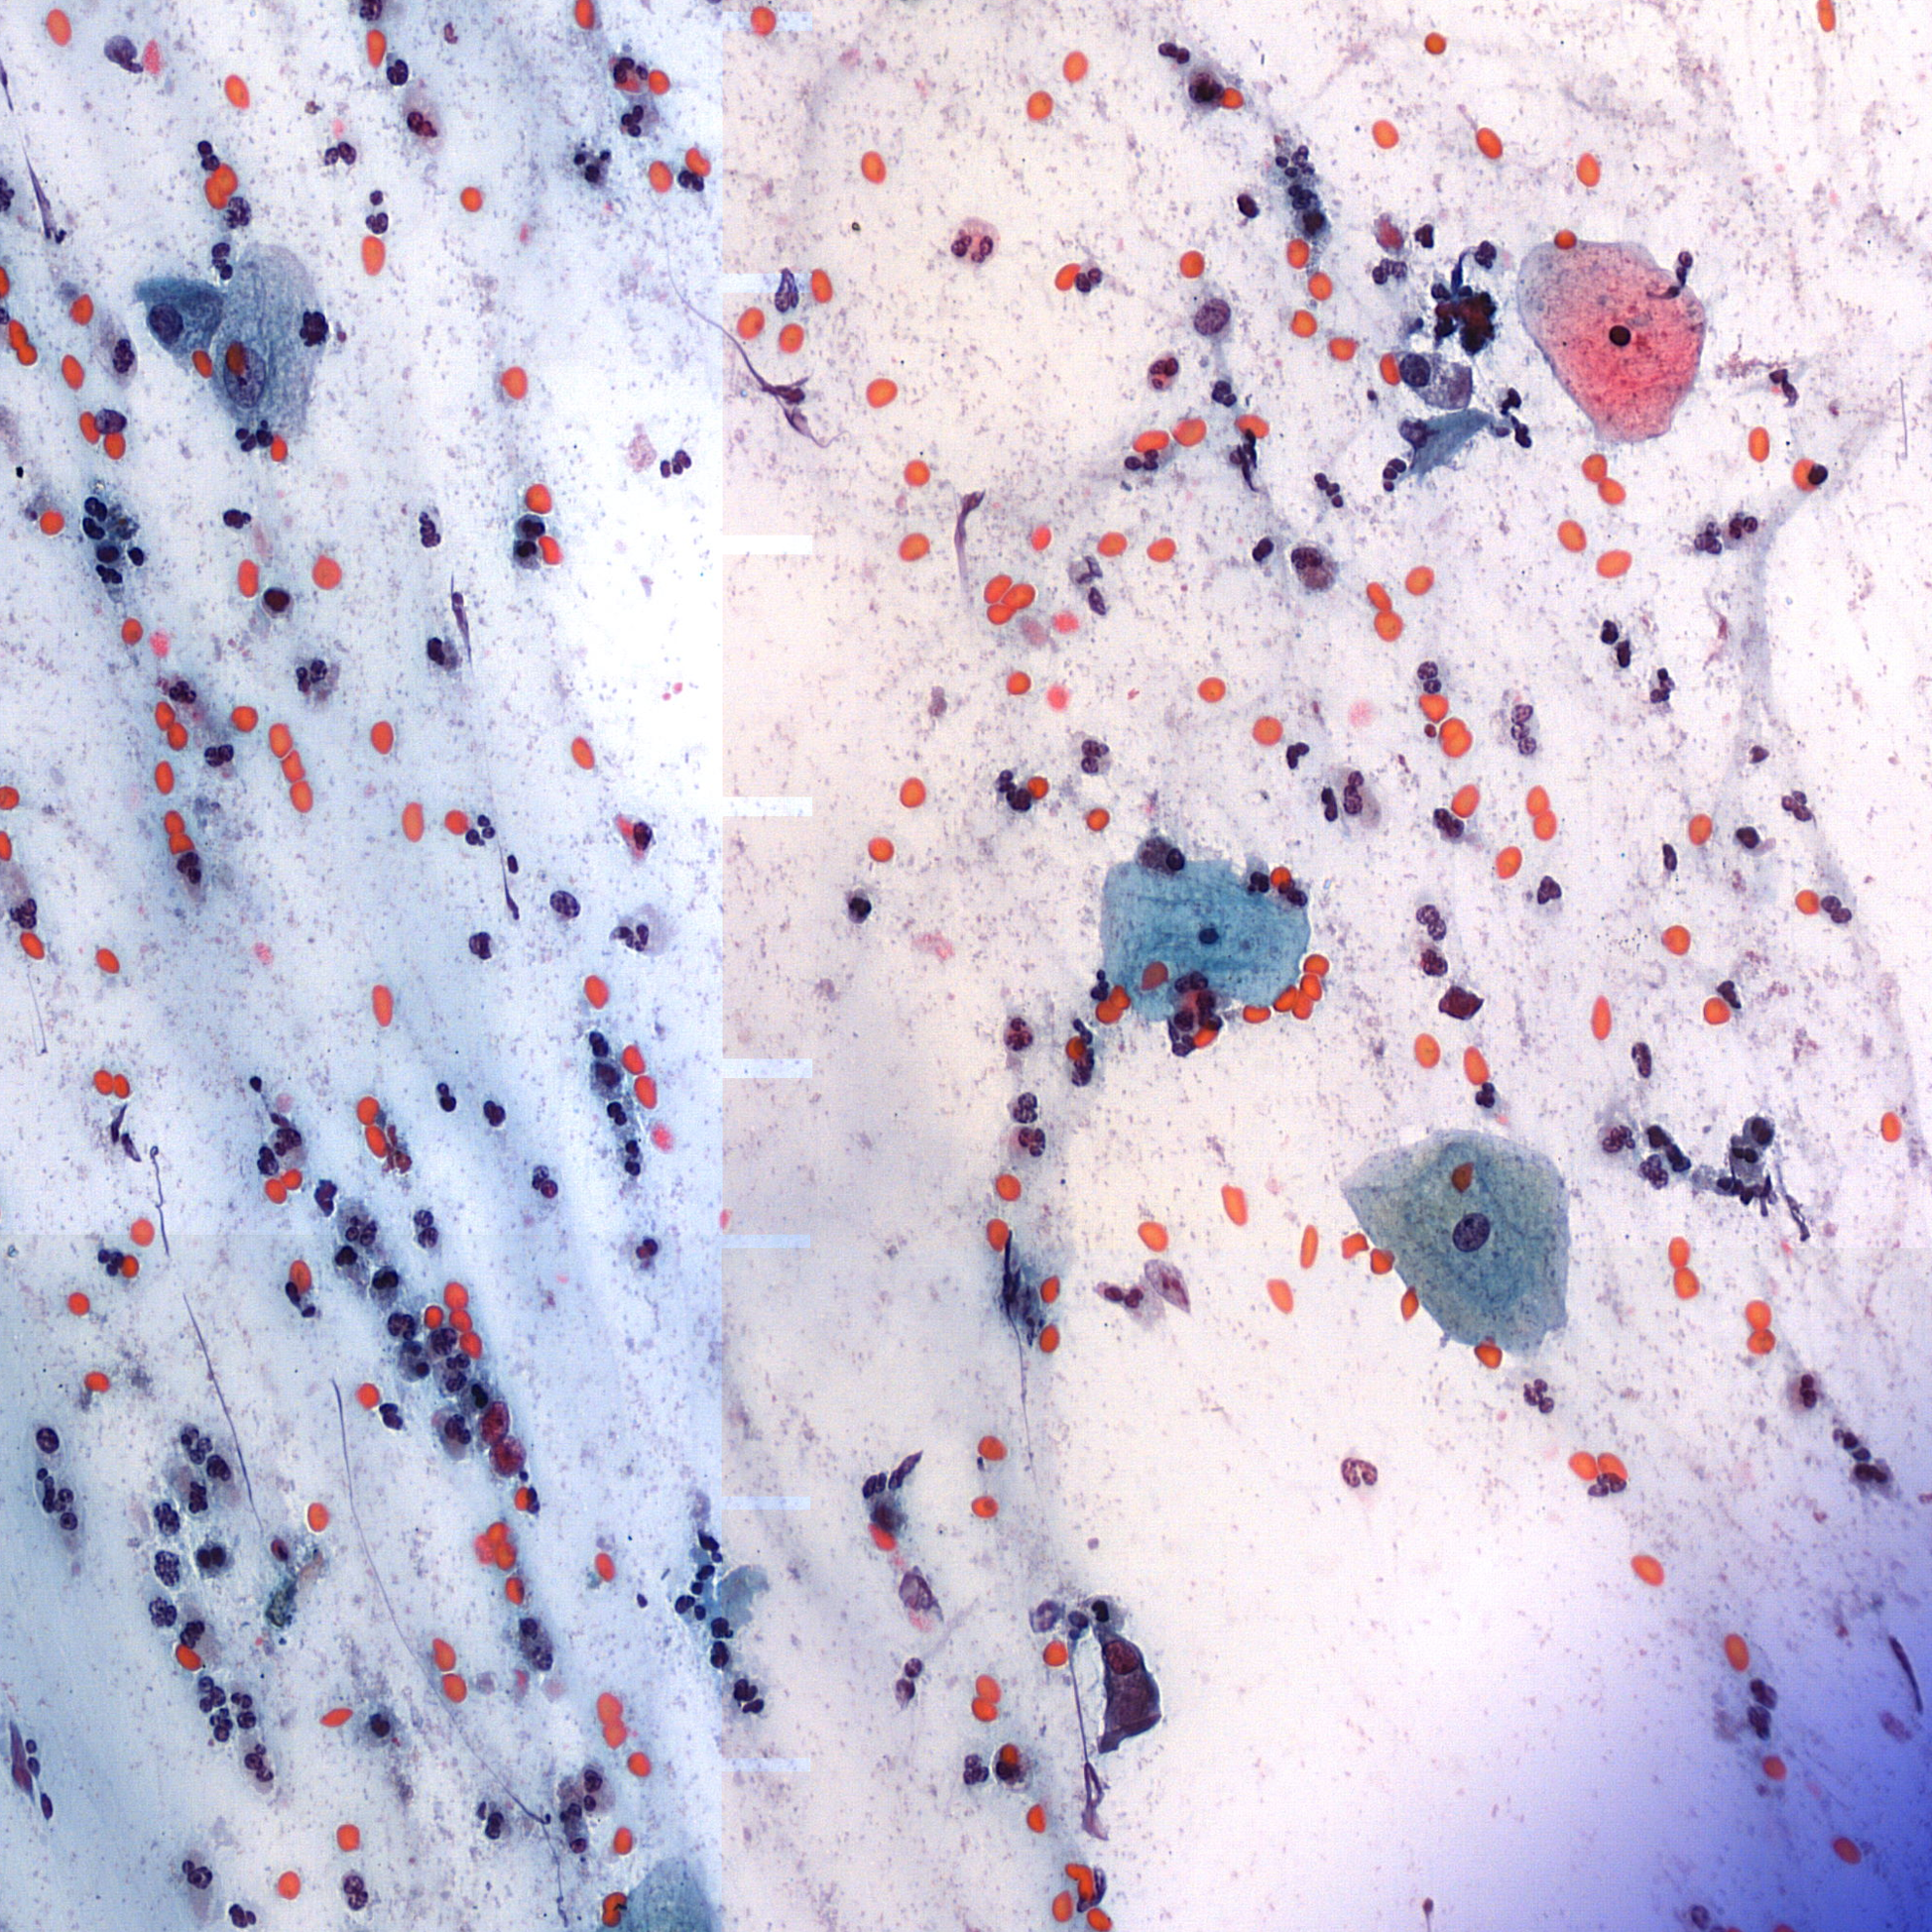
Digitized Pap smear, conventional preparation.
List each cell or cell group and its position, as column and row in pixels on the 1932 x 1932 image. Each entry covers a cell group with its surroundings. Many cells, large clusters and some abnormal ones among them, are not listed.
- column 591, row 28: not interpretable
- column 1618, row 342: normal cells (NILM)
- column 33, row 878: not interpretable
- column 1202, row 940: normal cells (NILM)
- column 1466, row 1242: normal cells (NILM)
- column 655, row 1893: not interpretable